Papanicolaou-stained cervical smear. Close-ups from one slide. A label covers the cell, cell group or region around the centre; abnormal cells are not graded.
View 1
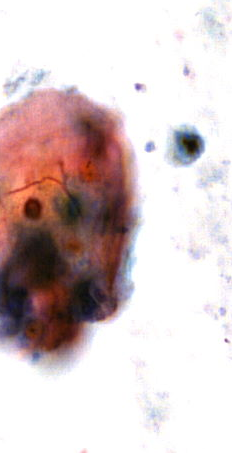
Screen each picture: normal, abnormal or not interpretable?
No epithelial abnormality (NILM).
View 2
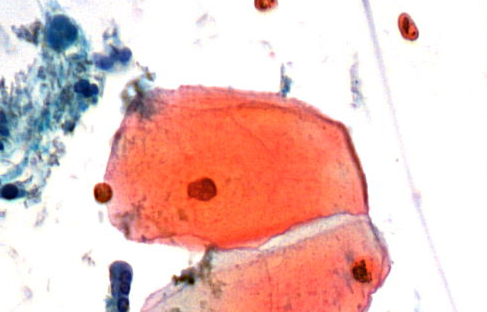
No epithelial abnormality (NILM).
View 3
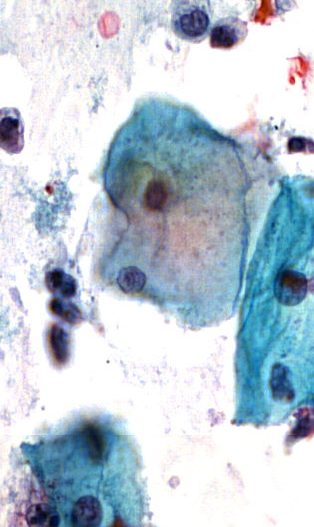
Interpretation: no epithelial abnormality (NILM).
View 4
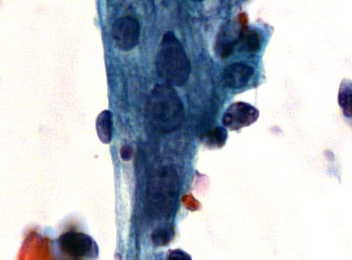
Interpretation: no epithelial abnormality (NILM).